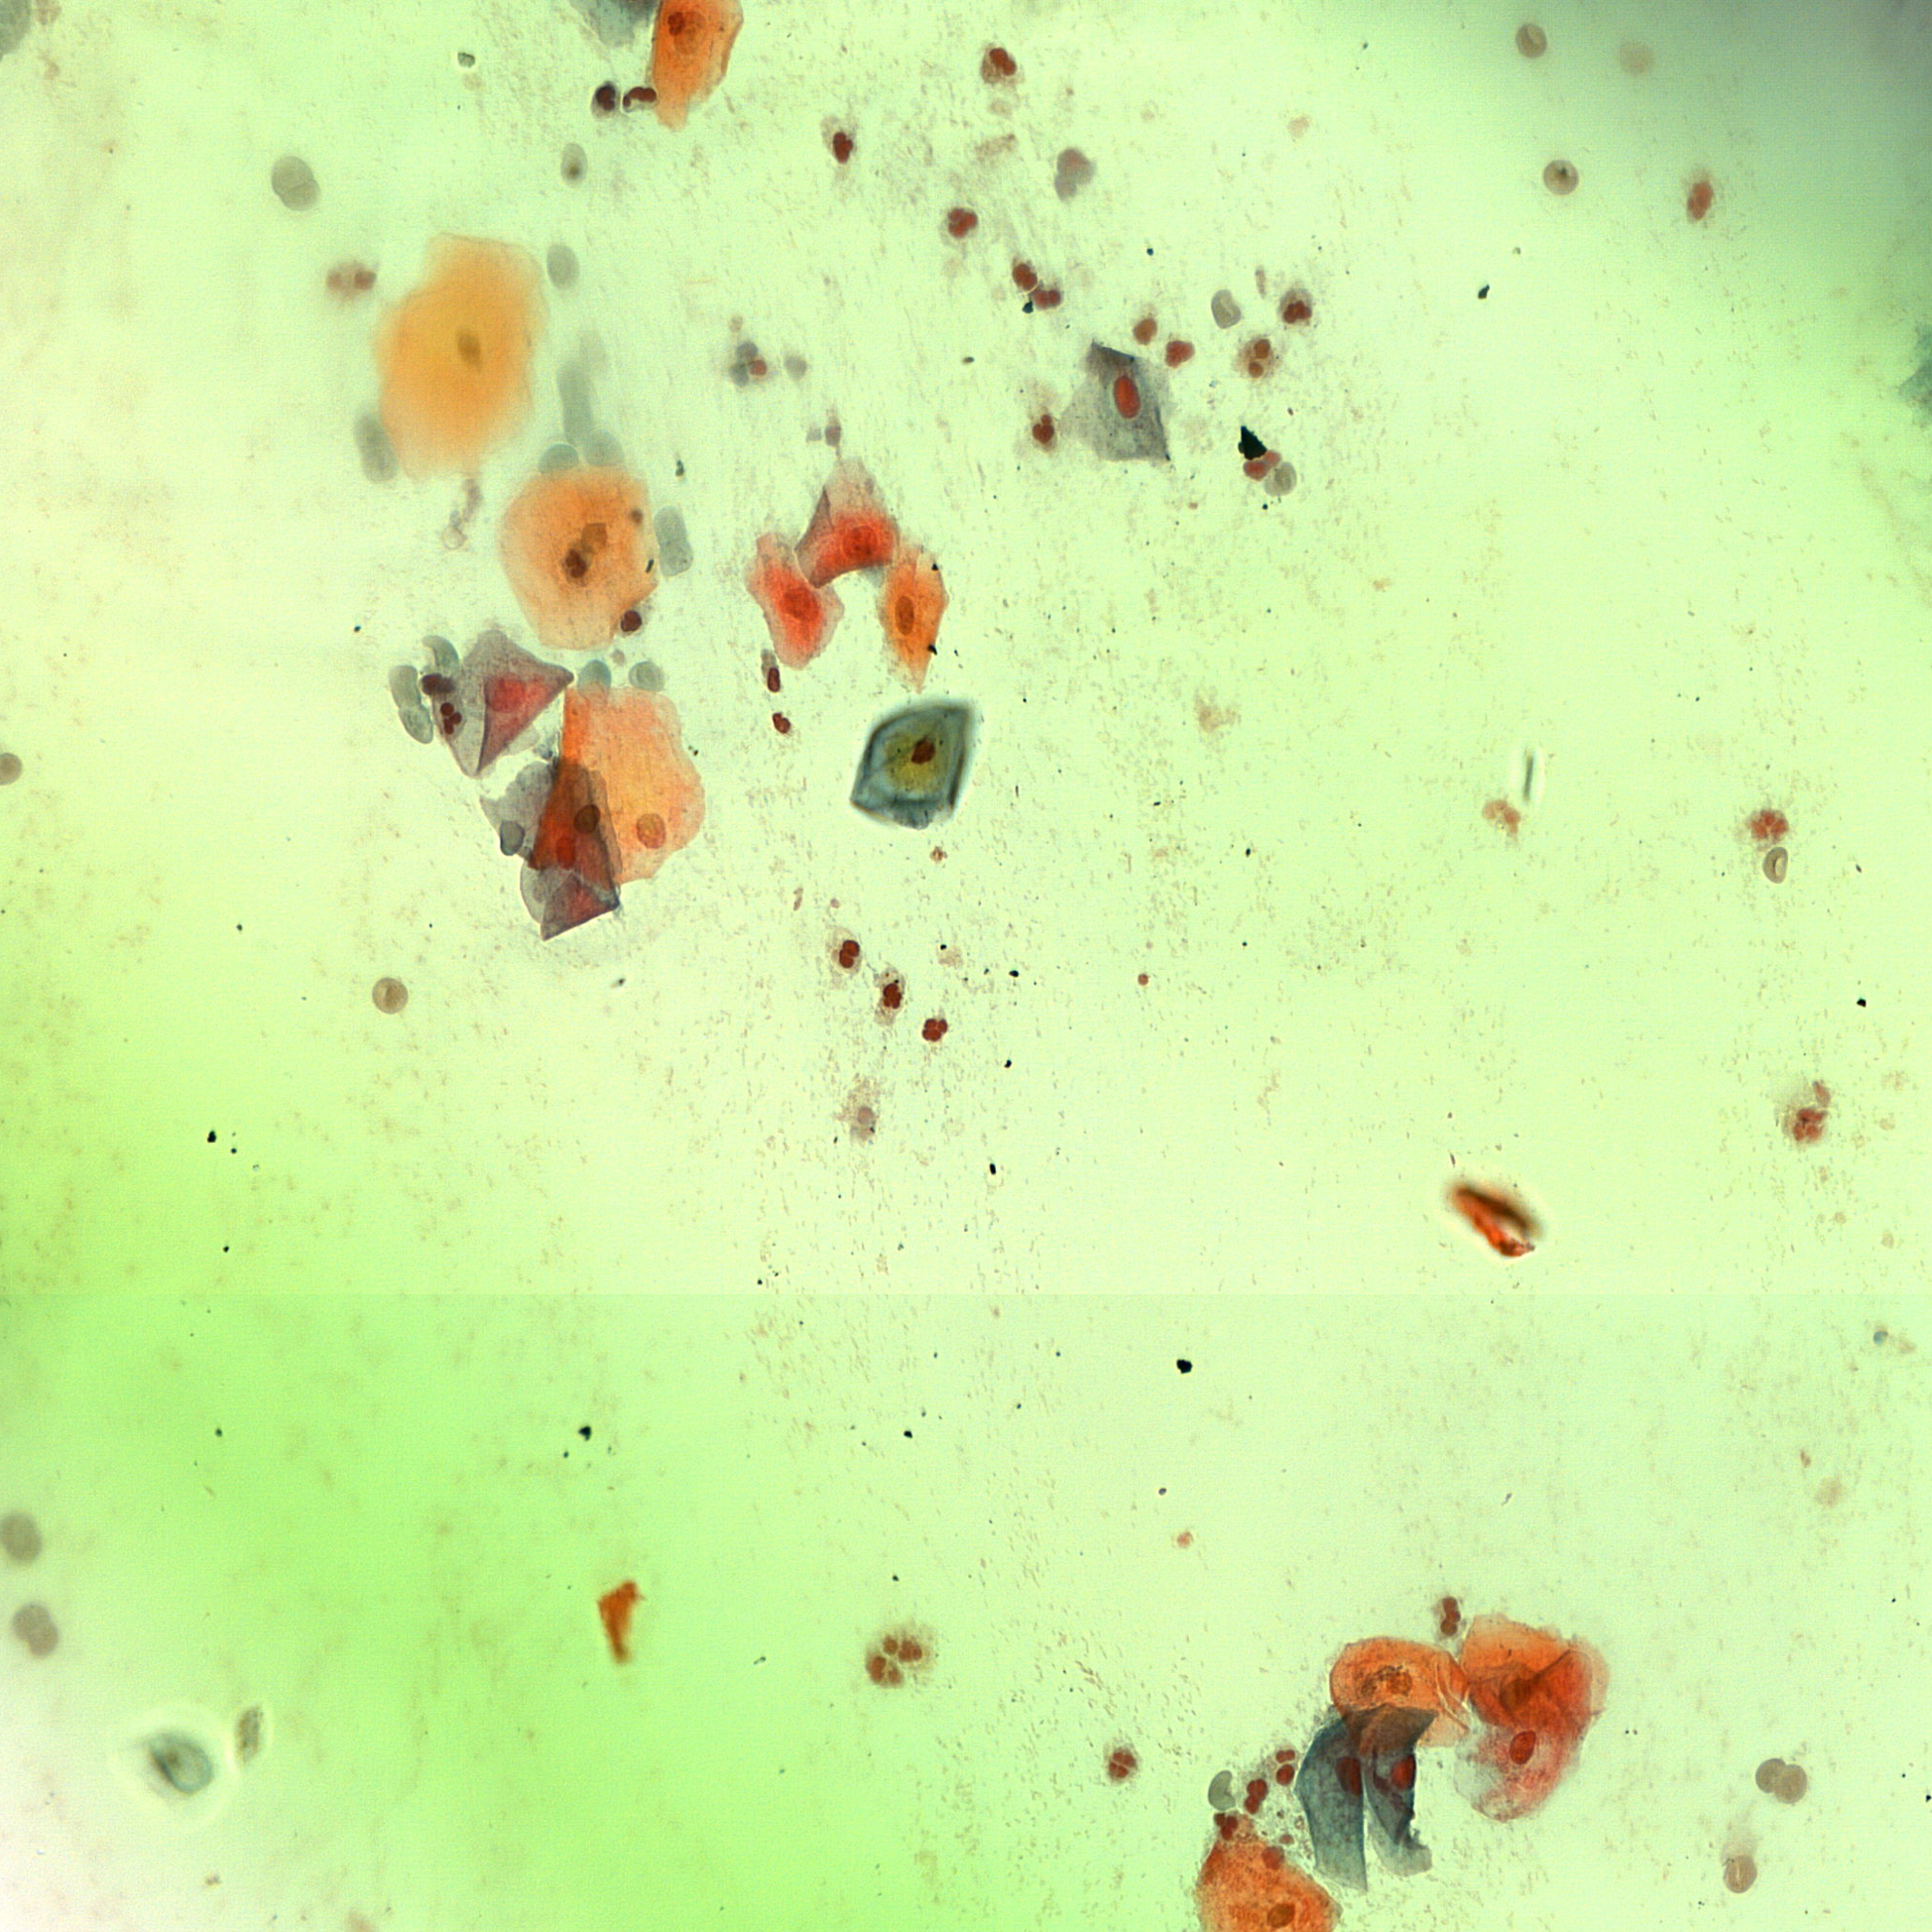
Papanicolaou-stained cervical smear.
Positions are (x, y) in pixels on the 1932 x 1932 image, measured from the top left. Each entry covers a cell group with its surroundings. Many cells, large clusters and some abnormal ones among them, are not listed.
No epithelial abnormality (NILM) at (695, 39)
No epithelial abnormality (NILM) at (802, 599)
No epithelial abnormality (NILM) at (642, 812)
No epithelial abnormality (NILM) at (1314, 1920)